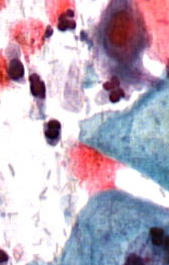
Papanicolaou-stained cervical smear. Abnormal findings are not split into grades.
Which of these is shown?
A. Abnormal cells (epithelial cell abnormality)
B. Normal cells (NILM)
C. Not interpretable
B. Normal cells (NILM)